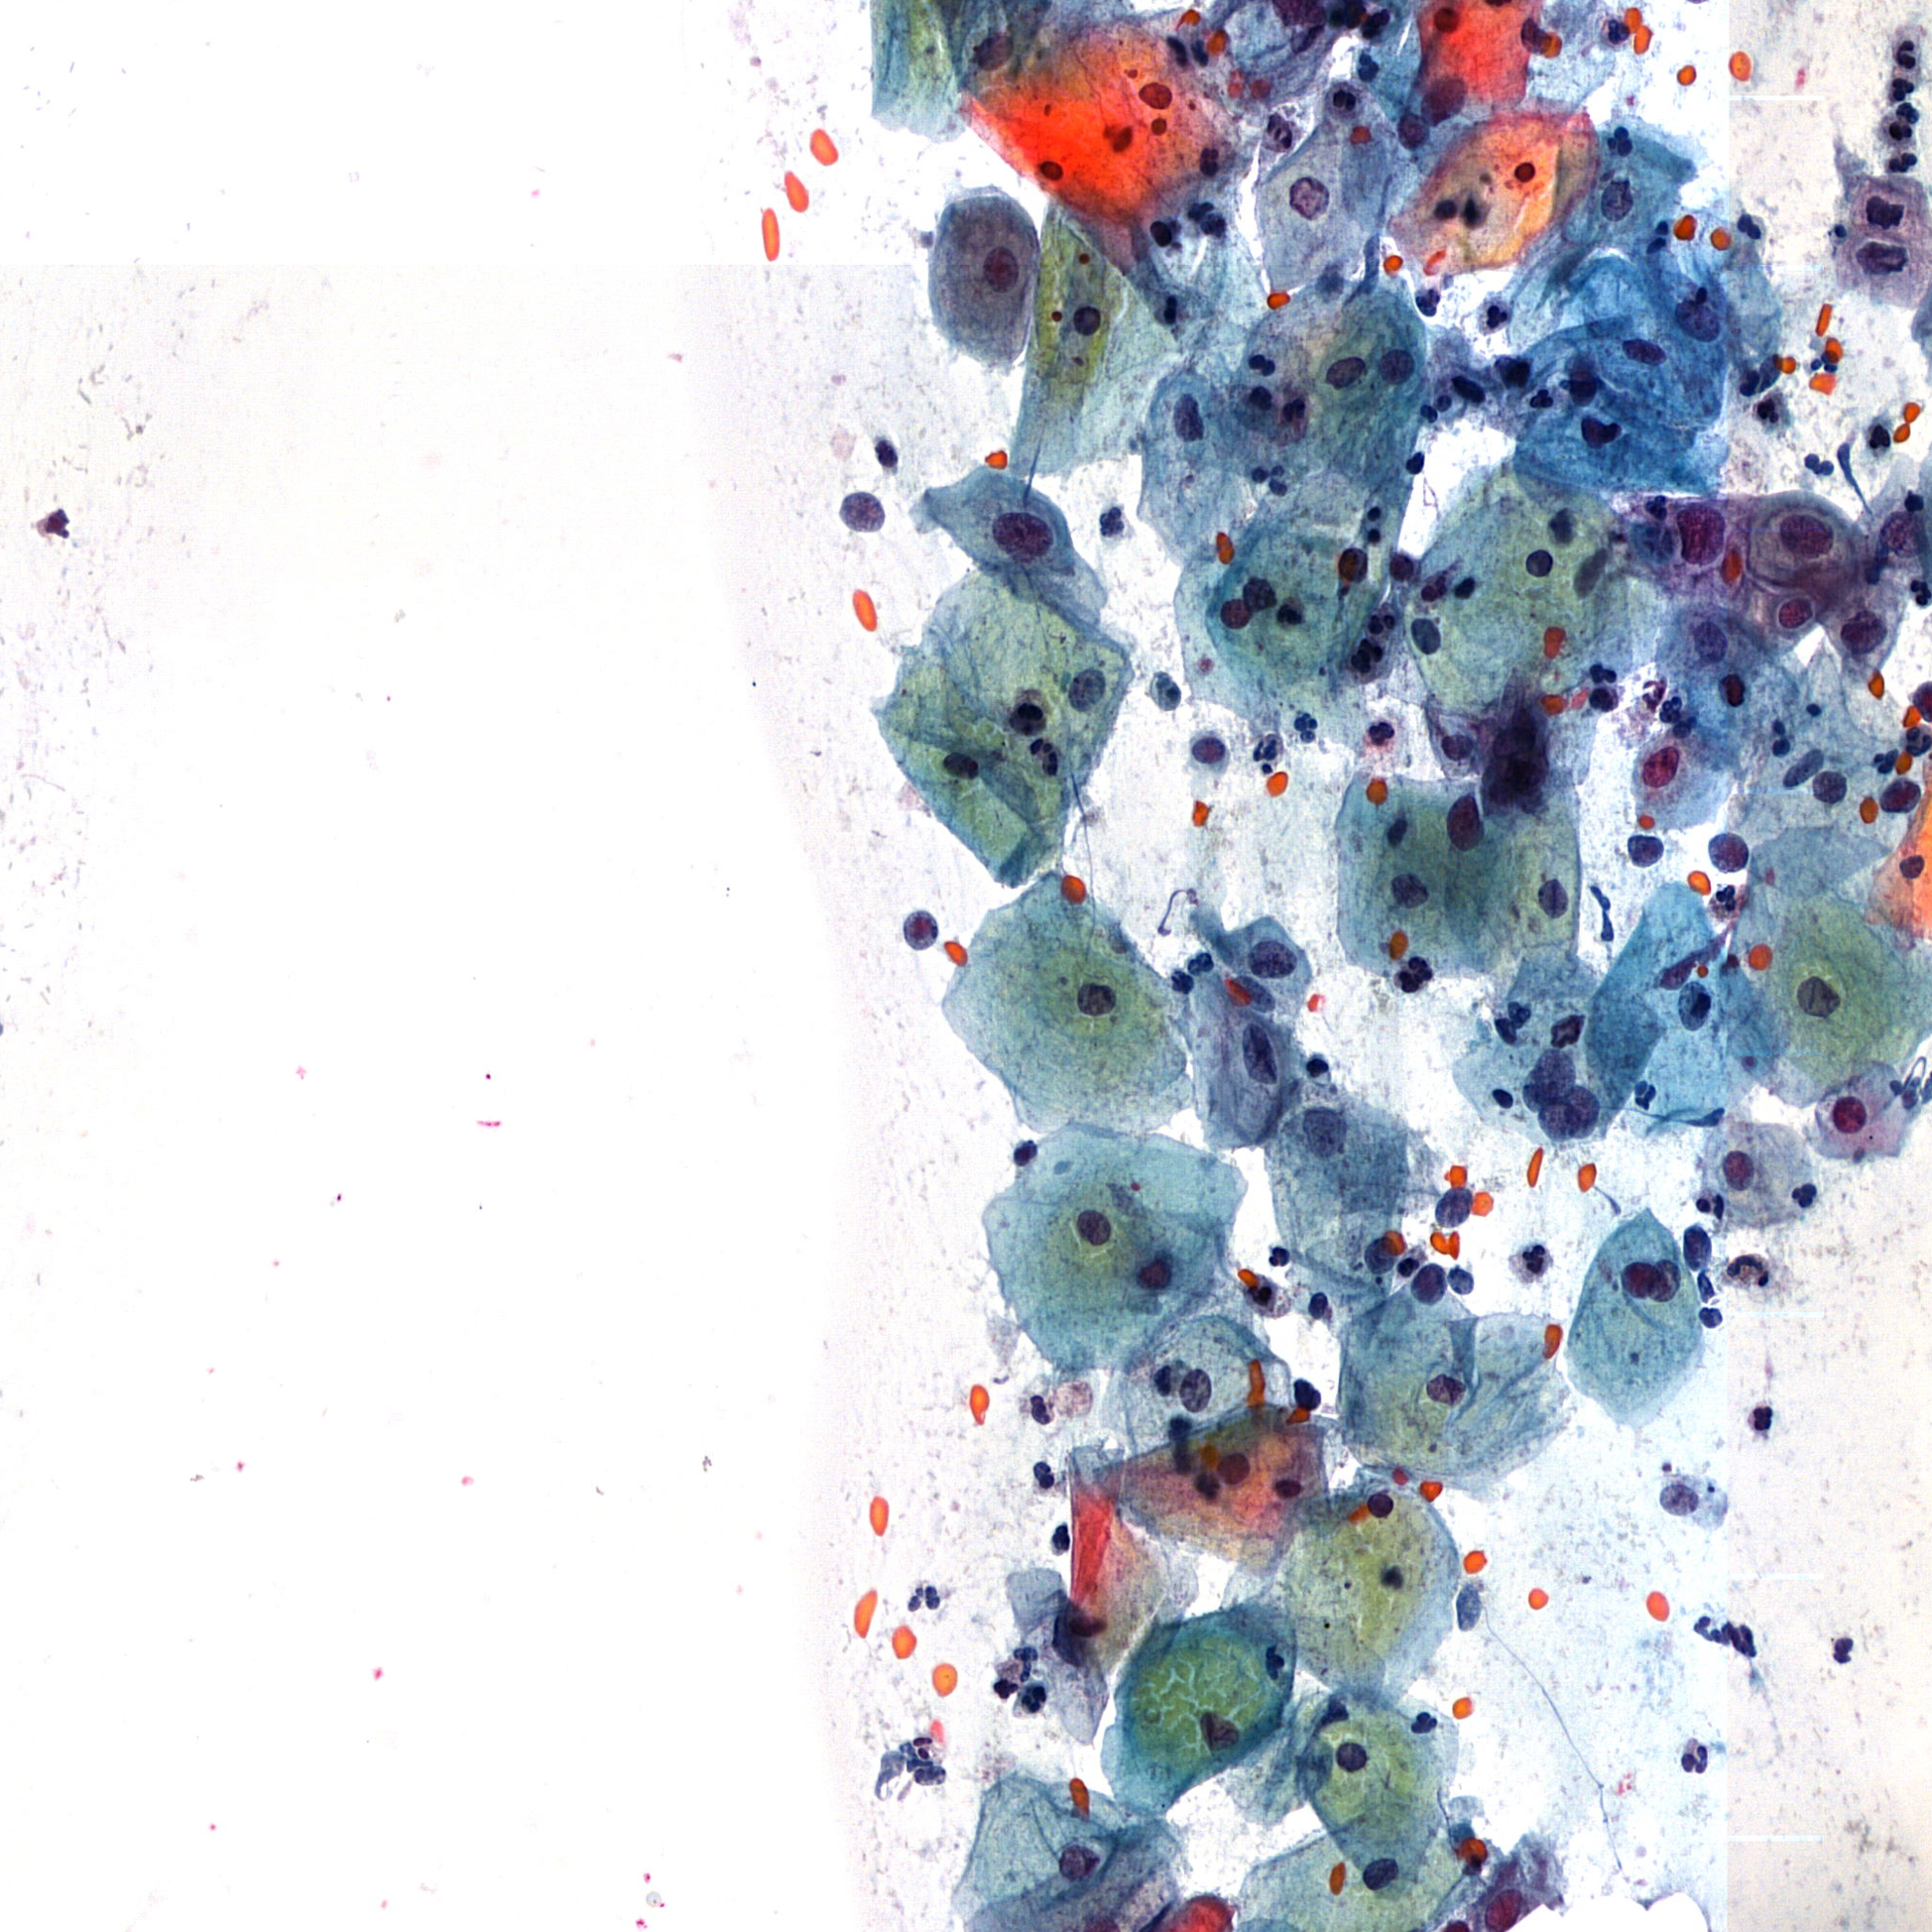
Cervical cytology (conventional smear), Papanicolaou stain.
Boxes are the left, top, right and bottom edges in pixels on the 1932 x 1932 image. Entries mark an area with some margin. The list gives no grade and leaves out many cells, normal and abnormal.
- left=1776, top=871, right=1932, bottom=1124: no epithelial abnormality (NILM)
- left=1481, top=1127, right=1804, bottom=1512: abnormal cells (epithelial cell abnormality)